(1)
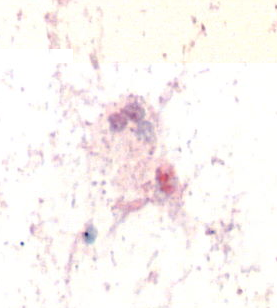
Digitized Pap smear, conventional preparation.
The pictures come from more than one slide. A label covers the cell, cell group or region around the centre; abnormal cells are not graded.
Classified as unsuitable for assessment.
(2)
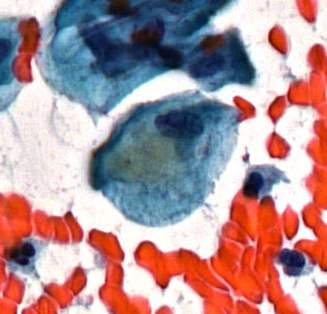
Abnormal epithelial cells.
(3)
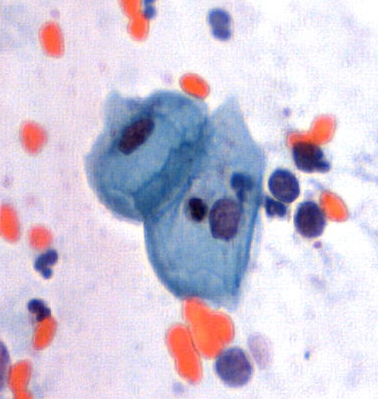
Normal, NILM.
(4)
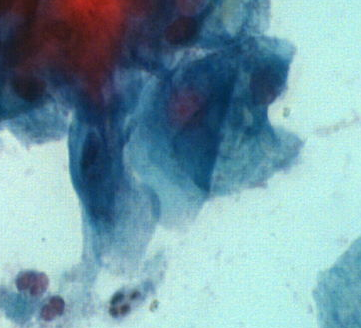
Classified as normal, NILM.
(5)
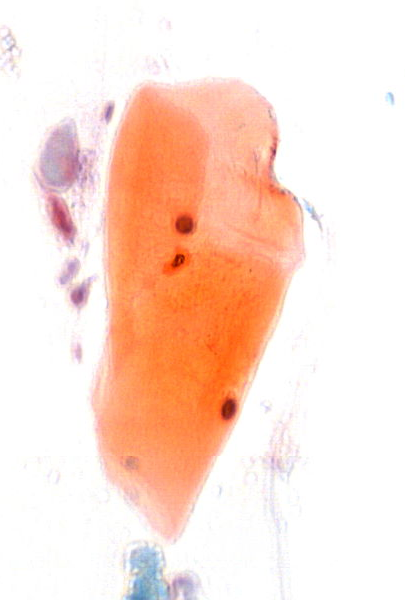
Seen here: normal, NILM.